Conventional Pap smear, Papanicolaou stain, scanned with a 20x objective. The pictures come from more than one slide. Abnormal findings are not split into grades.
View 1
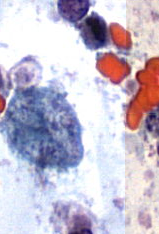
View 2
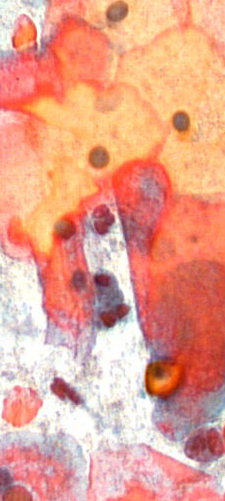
View 1: not interpretable
View 2: no epithelial abnormality (NILM)